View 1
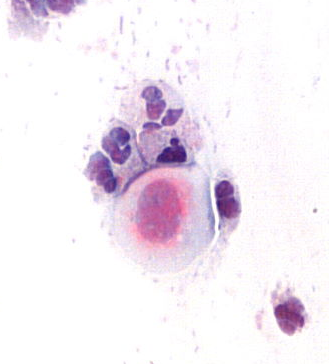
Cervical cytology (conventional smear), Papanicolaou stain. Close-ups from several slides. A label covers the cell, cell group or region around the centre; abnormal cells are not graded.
Screening result: abnormal epithelial cells
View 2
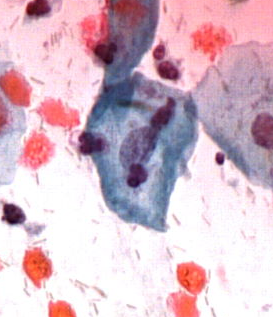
Screening result: negative for intraepithelial lesion or malignancy (NILM)
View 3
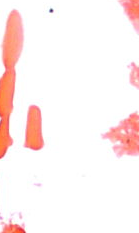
Screening result: unsuitable for assessment
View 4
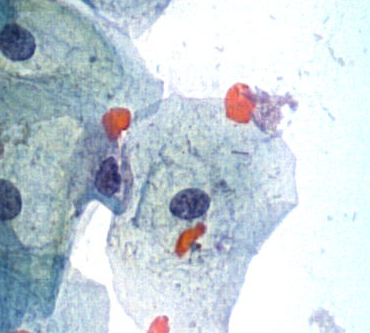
Screening result: negative for intraepithelial lesion or malignancy (NILM)